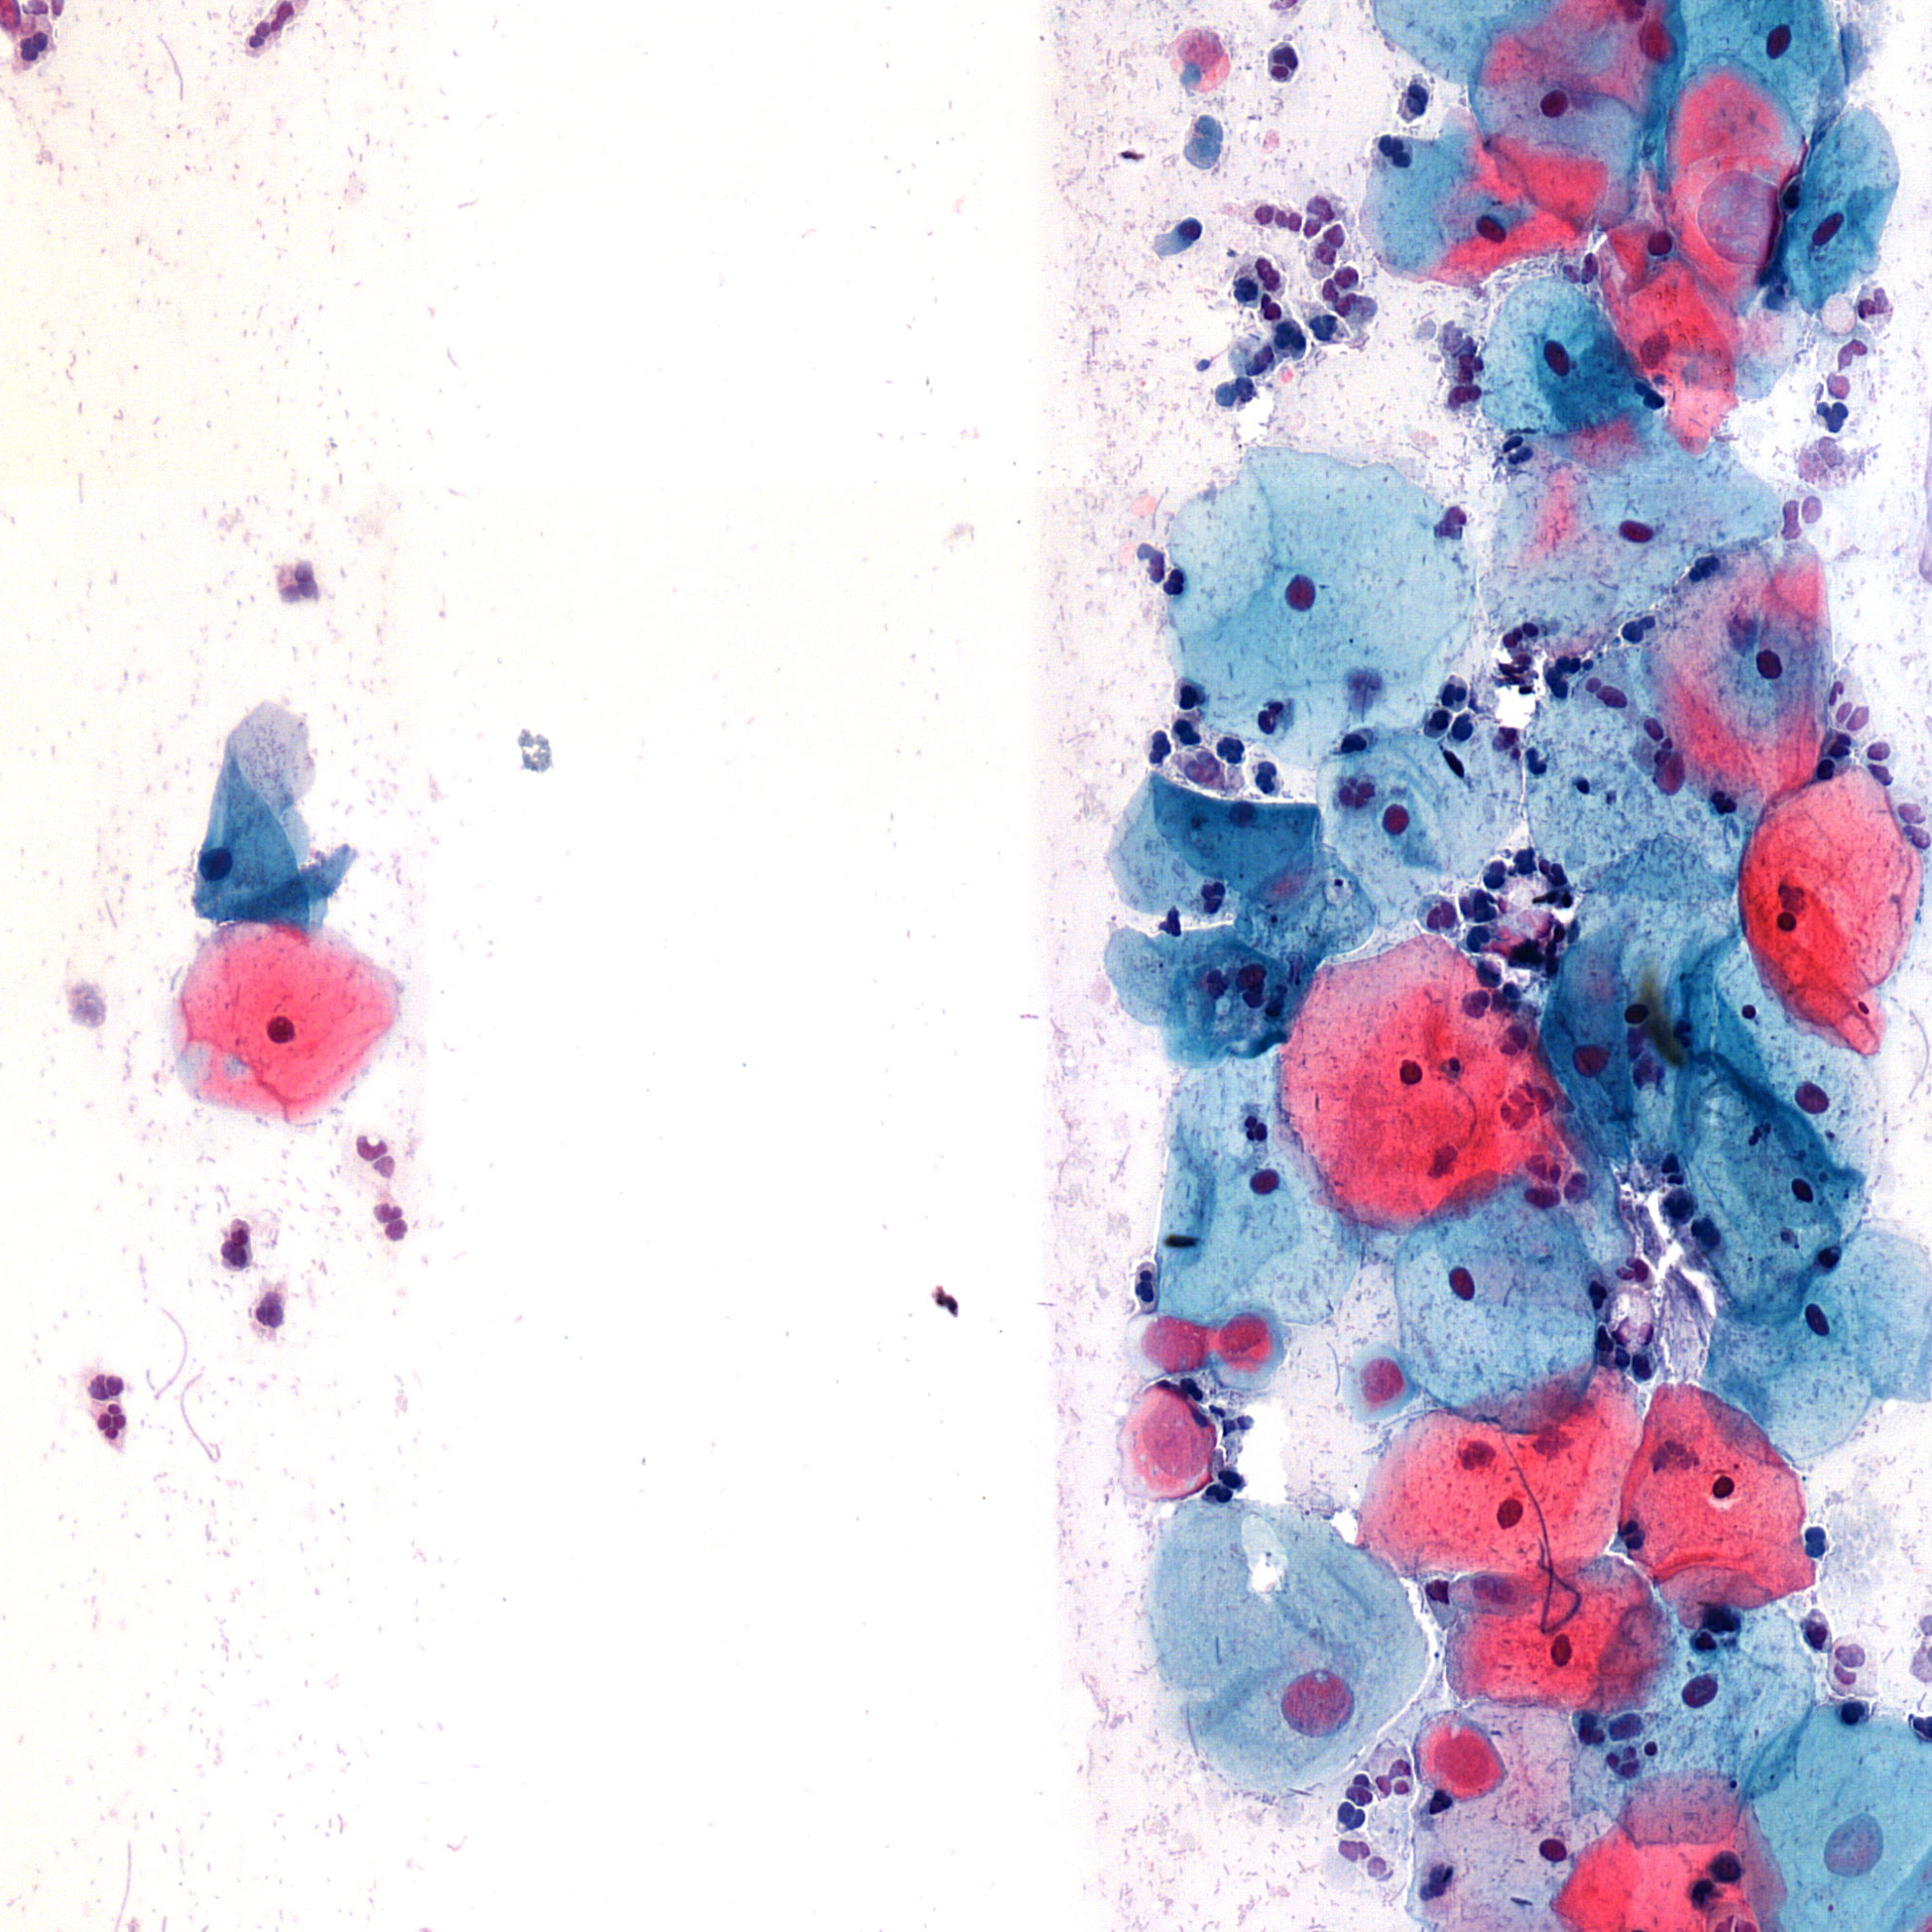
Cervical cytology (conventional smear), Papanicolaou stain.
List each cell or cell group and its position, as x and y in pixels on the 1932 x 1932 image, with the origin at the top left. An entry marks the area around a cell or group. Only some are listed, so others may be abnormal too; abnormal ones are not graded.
Normal cells (NILM) at x=1458, y=32
Normal cells (NILM) at x=1428, y=204
Normal cells (NILM) at x=1300, y=594
Normal cells (NILM) at x=255, y=830
Normal cells (NILM) at x=1878, y=941
Normal cells (NILM) at x=277, y=1036
Abnormal cells (epithelial cell abnormality) at x=1256, y=1236
Abnormal cells (epithelial cell abnormality) at x=1787, y=1785
Normal cells (NILM) at x=1635, y=1887